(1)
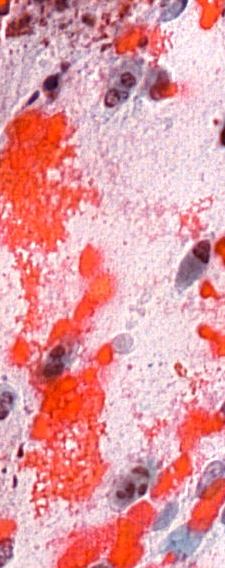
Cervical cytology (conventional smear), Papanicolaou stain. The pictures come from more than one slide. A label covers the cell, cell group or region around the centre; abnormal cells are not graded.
Screening result: unsuitable for assessment
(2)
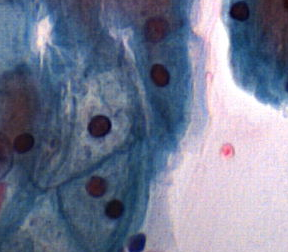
Screening result: negative for intraepithelial lesion or malignancy (NILM)
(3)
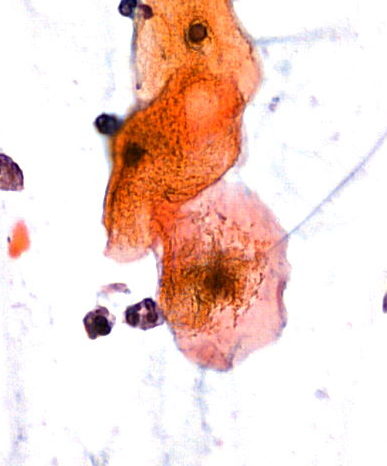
Screening result: negative for intraepithelial lesion or malignancy (NILM)
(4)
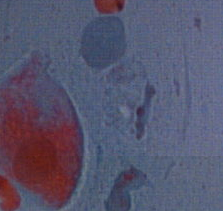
Screening result: unsuitable for assessment
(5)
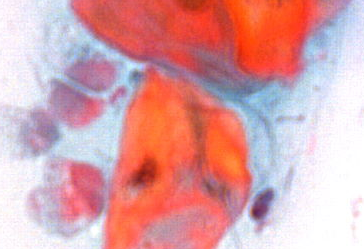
Screening result: negative for intraepithelial lesion or malignancy (NILM)
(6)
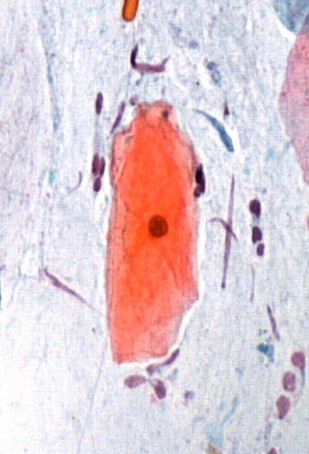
Screening result: negative for intraepithelial lesion or malignancy (NILM)
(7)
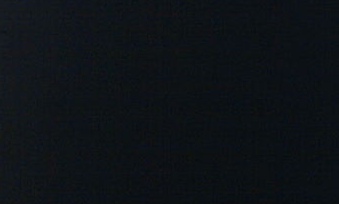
Screening result: unsuitable for assessment
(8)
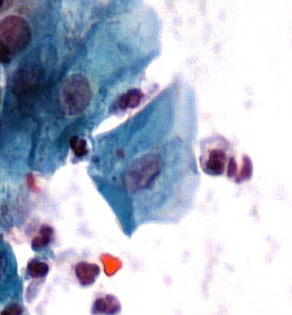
Screening result: epithelial cell abnormality